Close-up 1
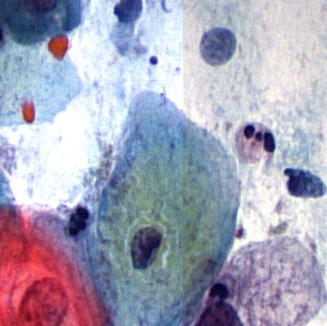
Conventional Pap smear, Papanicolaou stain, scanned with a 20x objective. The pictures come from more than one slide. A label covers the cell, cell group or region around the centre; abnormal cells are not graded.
Interpretation: epithelial cell abnormality.
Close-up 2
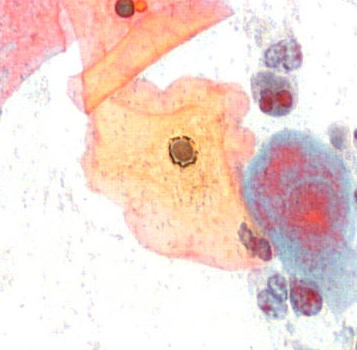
No epithelial abnormality (NILM).
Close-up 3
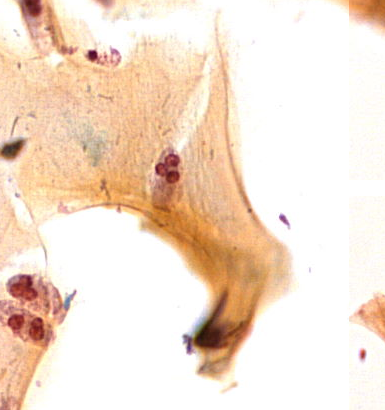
Interpretation: not interpretable.
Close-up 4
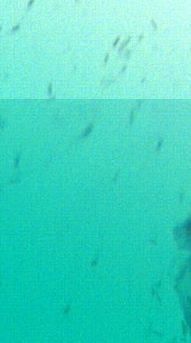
Interpretation: not interpretable.